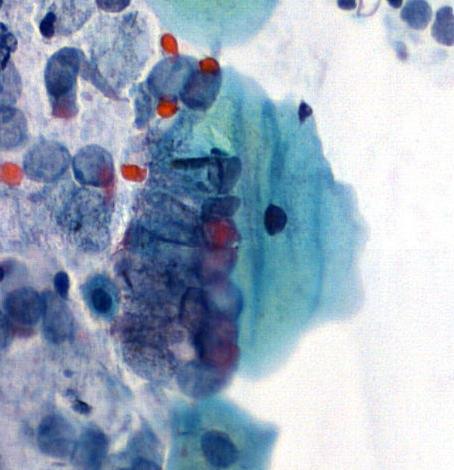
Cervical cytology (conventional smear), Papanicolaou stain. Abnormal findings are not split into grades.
Seen here: normal cells (NILM).